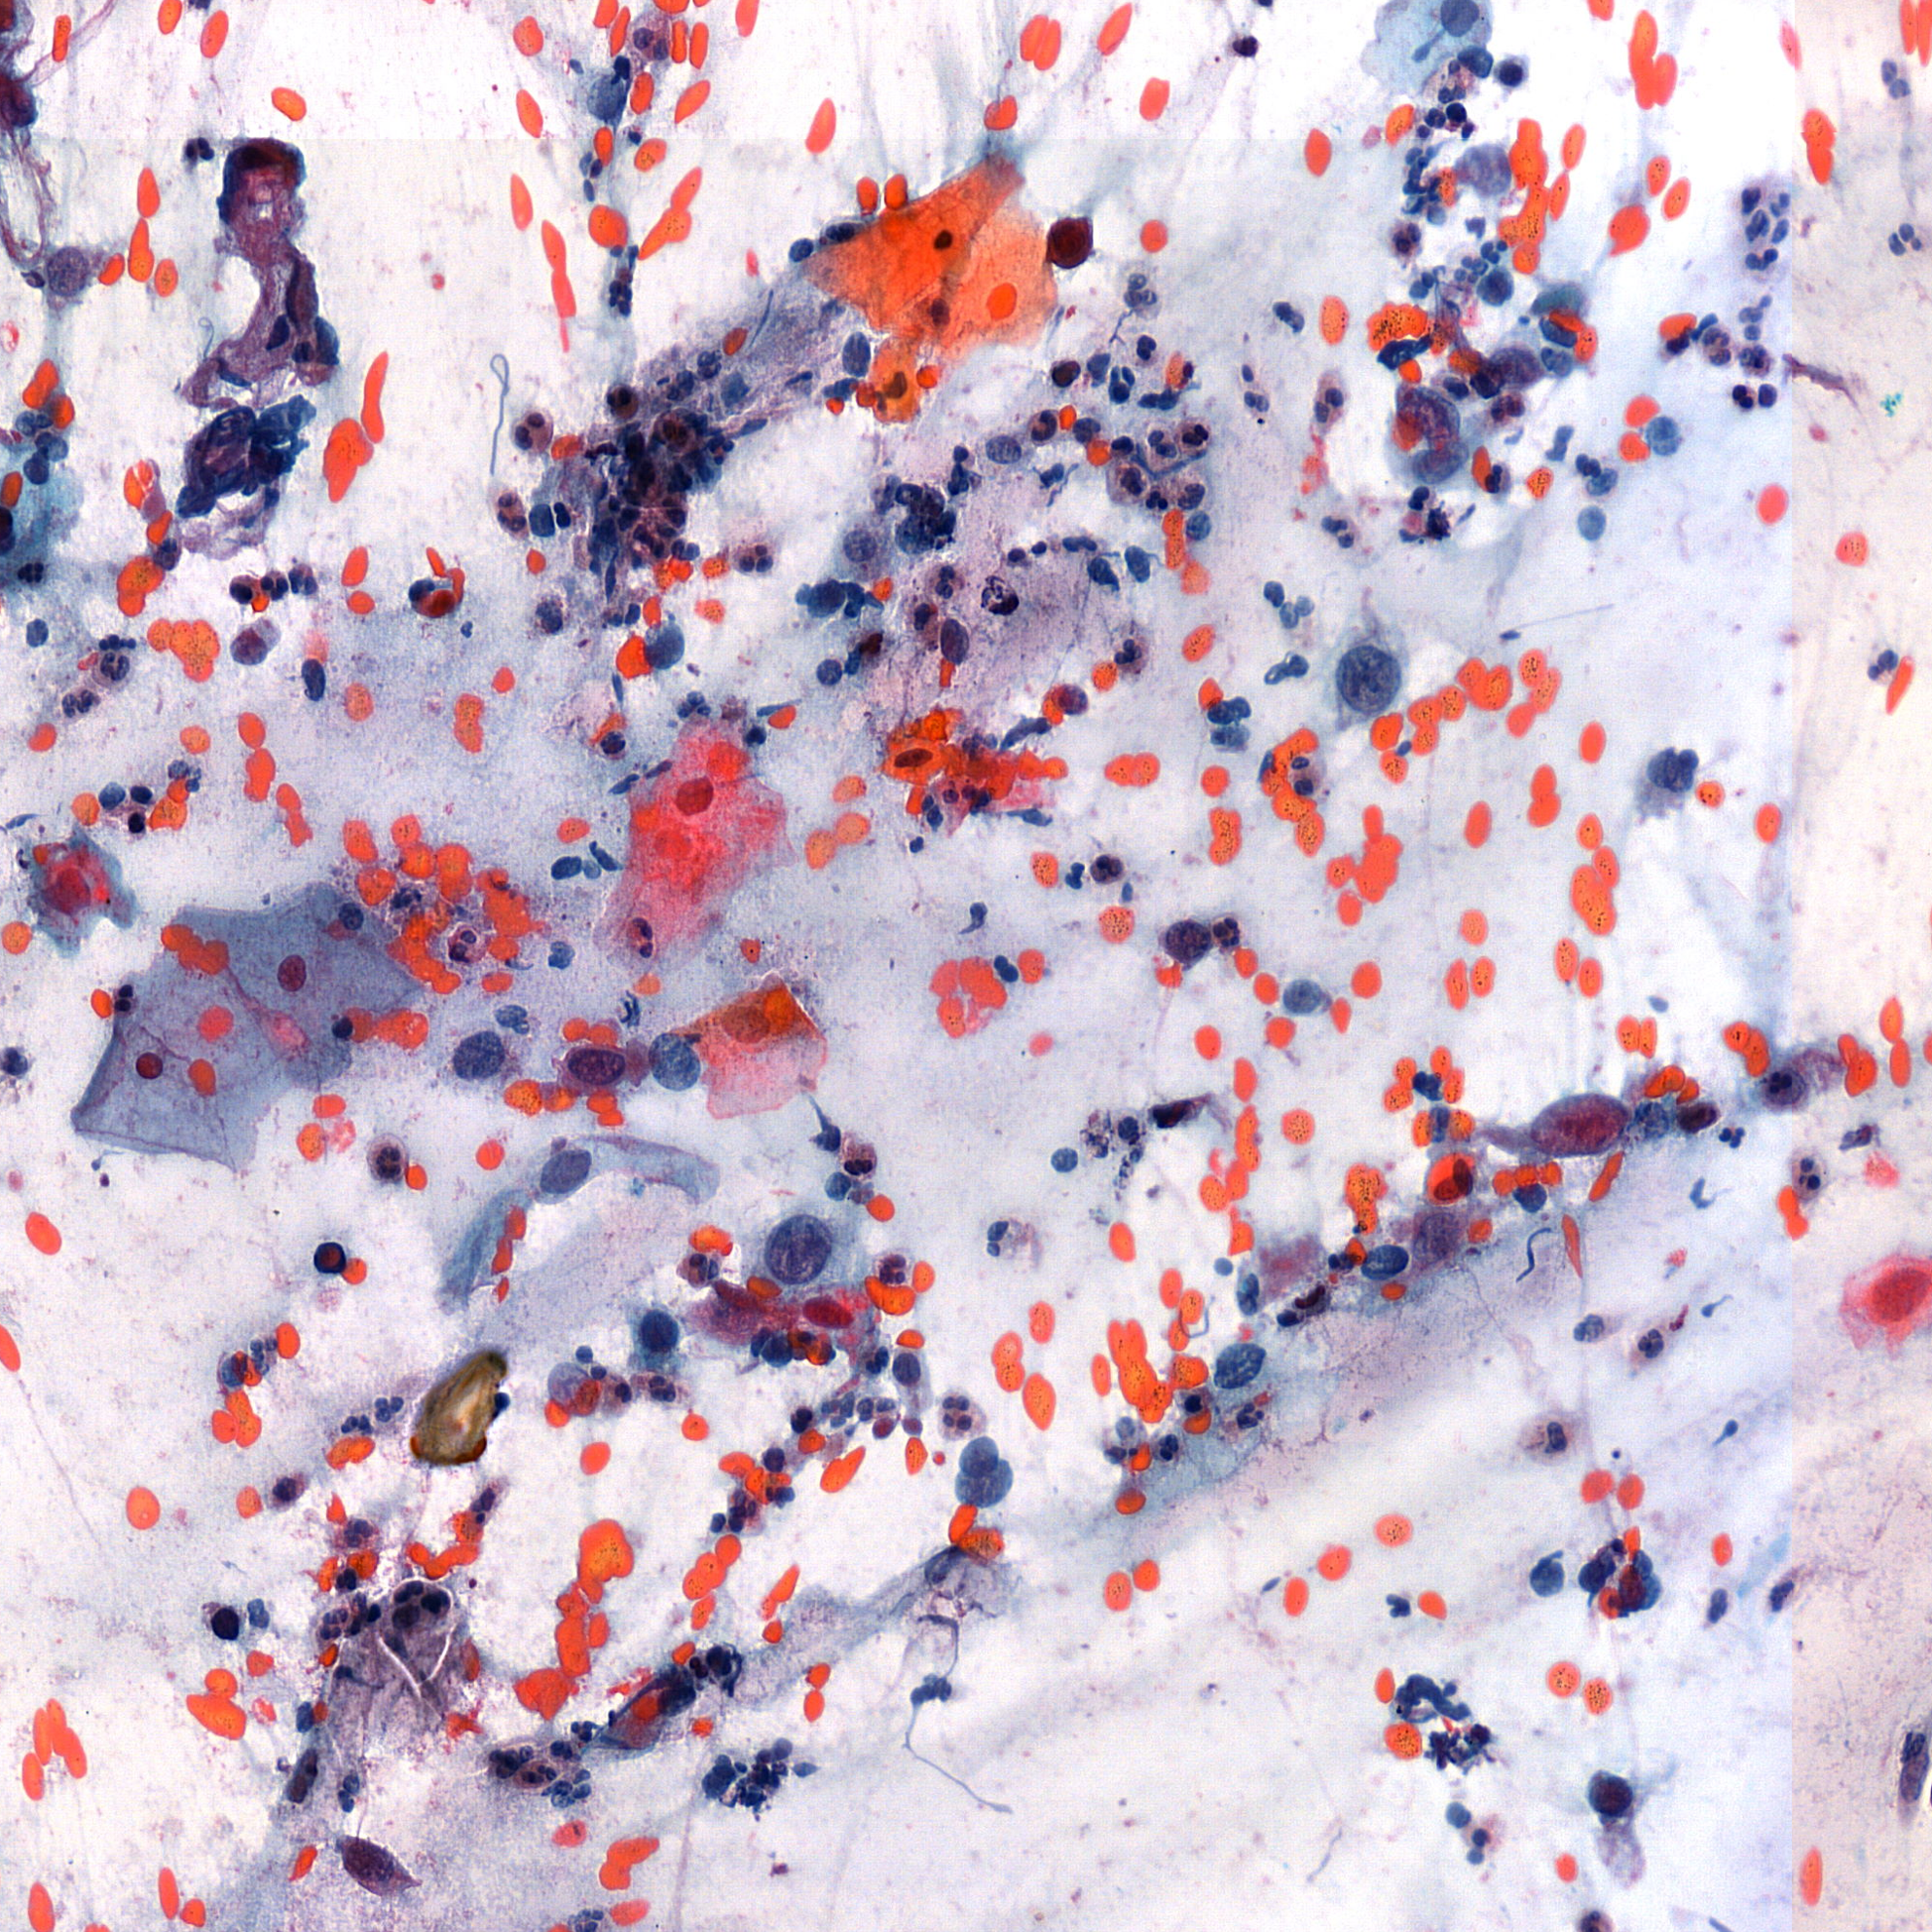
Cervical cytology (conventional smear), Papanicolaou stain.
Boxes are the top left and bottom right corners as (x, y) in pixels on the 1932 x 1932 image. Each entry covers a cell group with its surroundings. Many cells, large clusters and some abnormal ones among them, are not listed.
- (1358, 271), (1587, 477): epithelial cell abnormality
- (820, 649), (1108, 902): epithelial cell abnormality
- (618, 1200), (847, 1423): epithelial cell abnormality